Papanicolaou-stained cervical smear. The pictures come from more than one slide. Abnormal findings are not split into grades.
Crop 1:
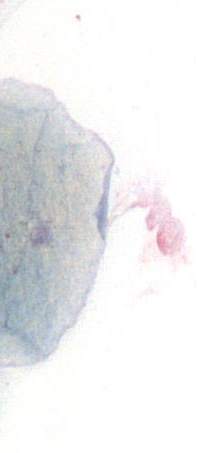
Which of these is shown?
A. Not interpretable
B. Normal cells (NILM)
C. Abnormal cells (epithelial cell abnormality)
A. Not interpretable
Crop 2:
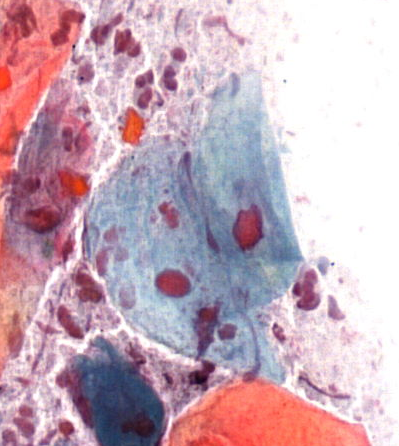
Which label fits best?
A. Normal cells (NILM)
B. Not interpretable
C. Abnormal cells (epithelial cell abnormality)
A. Normal cells (NILM)
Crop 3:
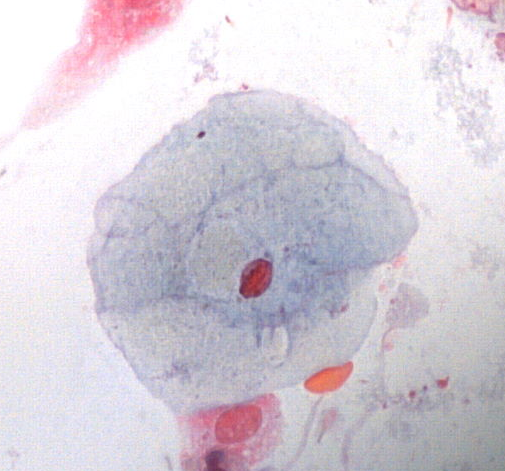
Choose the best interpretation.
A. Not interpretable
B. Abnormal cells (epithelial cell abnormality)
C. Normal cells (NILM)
C. Normal cells (NILM)